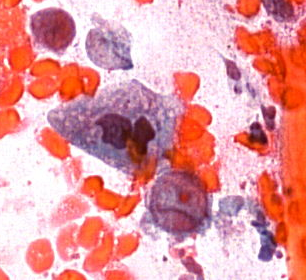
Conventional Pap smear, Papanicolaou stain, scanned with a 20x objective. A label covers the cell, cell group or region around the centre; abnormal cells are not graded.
{"screening_result": "abnormal cells (epithelial cell abnormality)"}